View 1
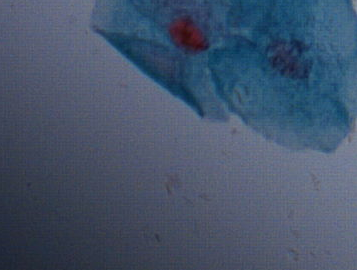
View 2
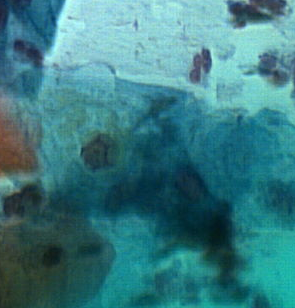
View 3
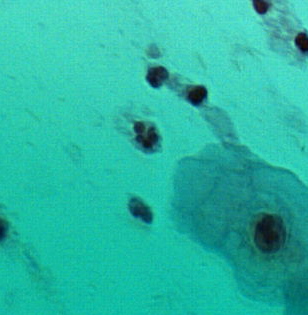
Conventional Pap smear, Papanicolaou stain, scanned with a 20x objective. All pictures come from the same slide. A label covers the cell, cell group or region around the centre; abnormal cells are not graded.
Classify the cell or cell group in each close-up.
View 1: normal cells (NILM)
View 2: normal cells (NILM)
View 3: normal cells (NILM)